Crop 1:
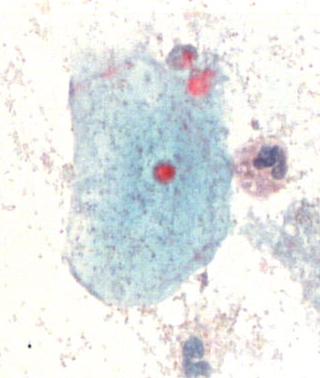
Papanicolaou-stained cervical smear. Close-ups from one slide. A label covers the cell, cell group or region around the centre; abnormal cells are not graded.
Interpretation: normal cells (NILM).
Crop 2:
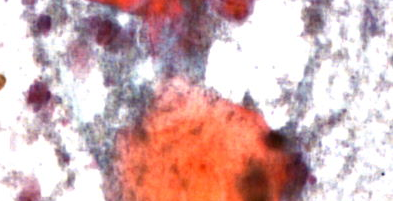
Read as not suitable for evaluation.
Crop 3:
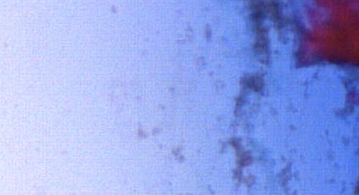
Classified as not suitable for evaluation.
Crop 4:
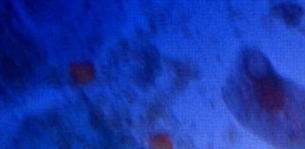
Seen here: not suitable for evaluation.